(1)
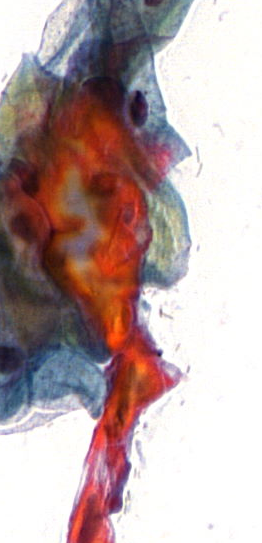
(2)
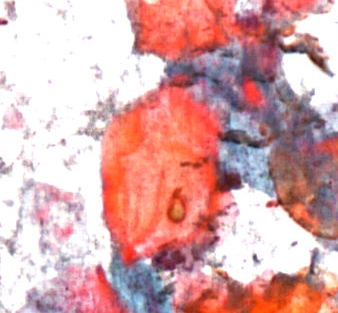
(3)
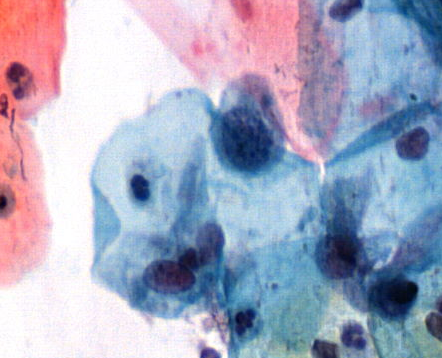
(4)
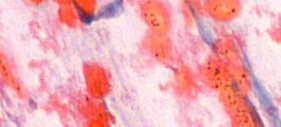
Digitized Pap smear, conventional preparation.
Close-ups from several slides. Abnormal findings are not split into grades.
Image 1: unsuitable for assessment
Image 2: unsuitable for assessment
Image 3: abnormal cells (epithelial cell abnormality)
Image 4: unsuitable for assessment